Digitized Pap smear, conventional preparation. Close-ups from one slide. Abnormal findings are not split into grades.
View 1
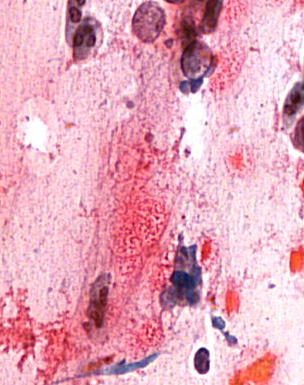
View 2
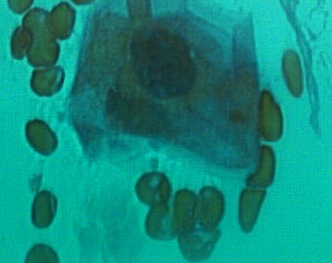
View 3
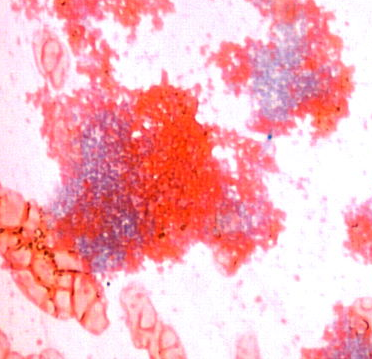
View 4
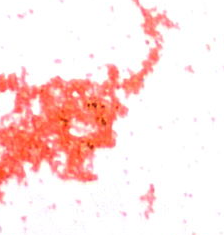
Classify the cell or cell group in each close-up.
View 1: not suitable for evaluation
View 2: abnormal epithelial cells
View 3: not suitable for evaluation
View 4: not suitable for evaluation